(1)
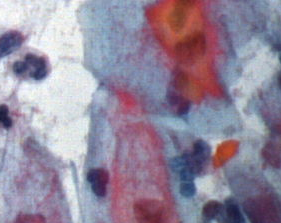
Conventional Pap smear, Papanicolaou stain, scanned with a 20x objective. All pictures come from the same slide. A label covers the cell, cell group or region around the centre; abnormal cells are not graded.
Screening result: not interpretable
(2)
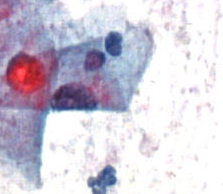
Screening result: not interpretable
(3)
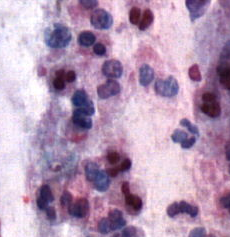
Screening result: not interpretable
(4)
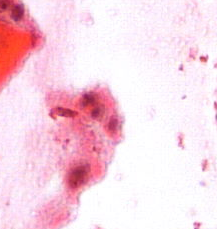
Screening result: not interpretable